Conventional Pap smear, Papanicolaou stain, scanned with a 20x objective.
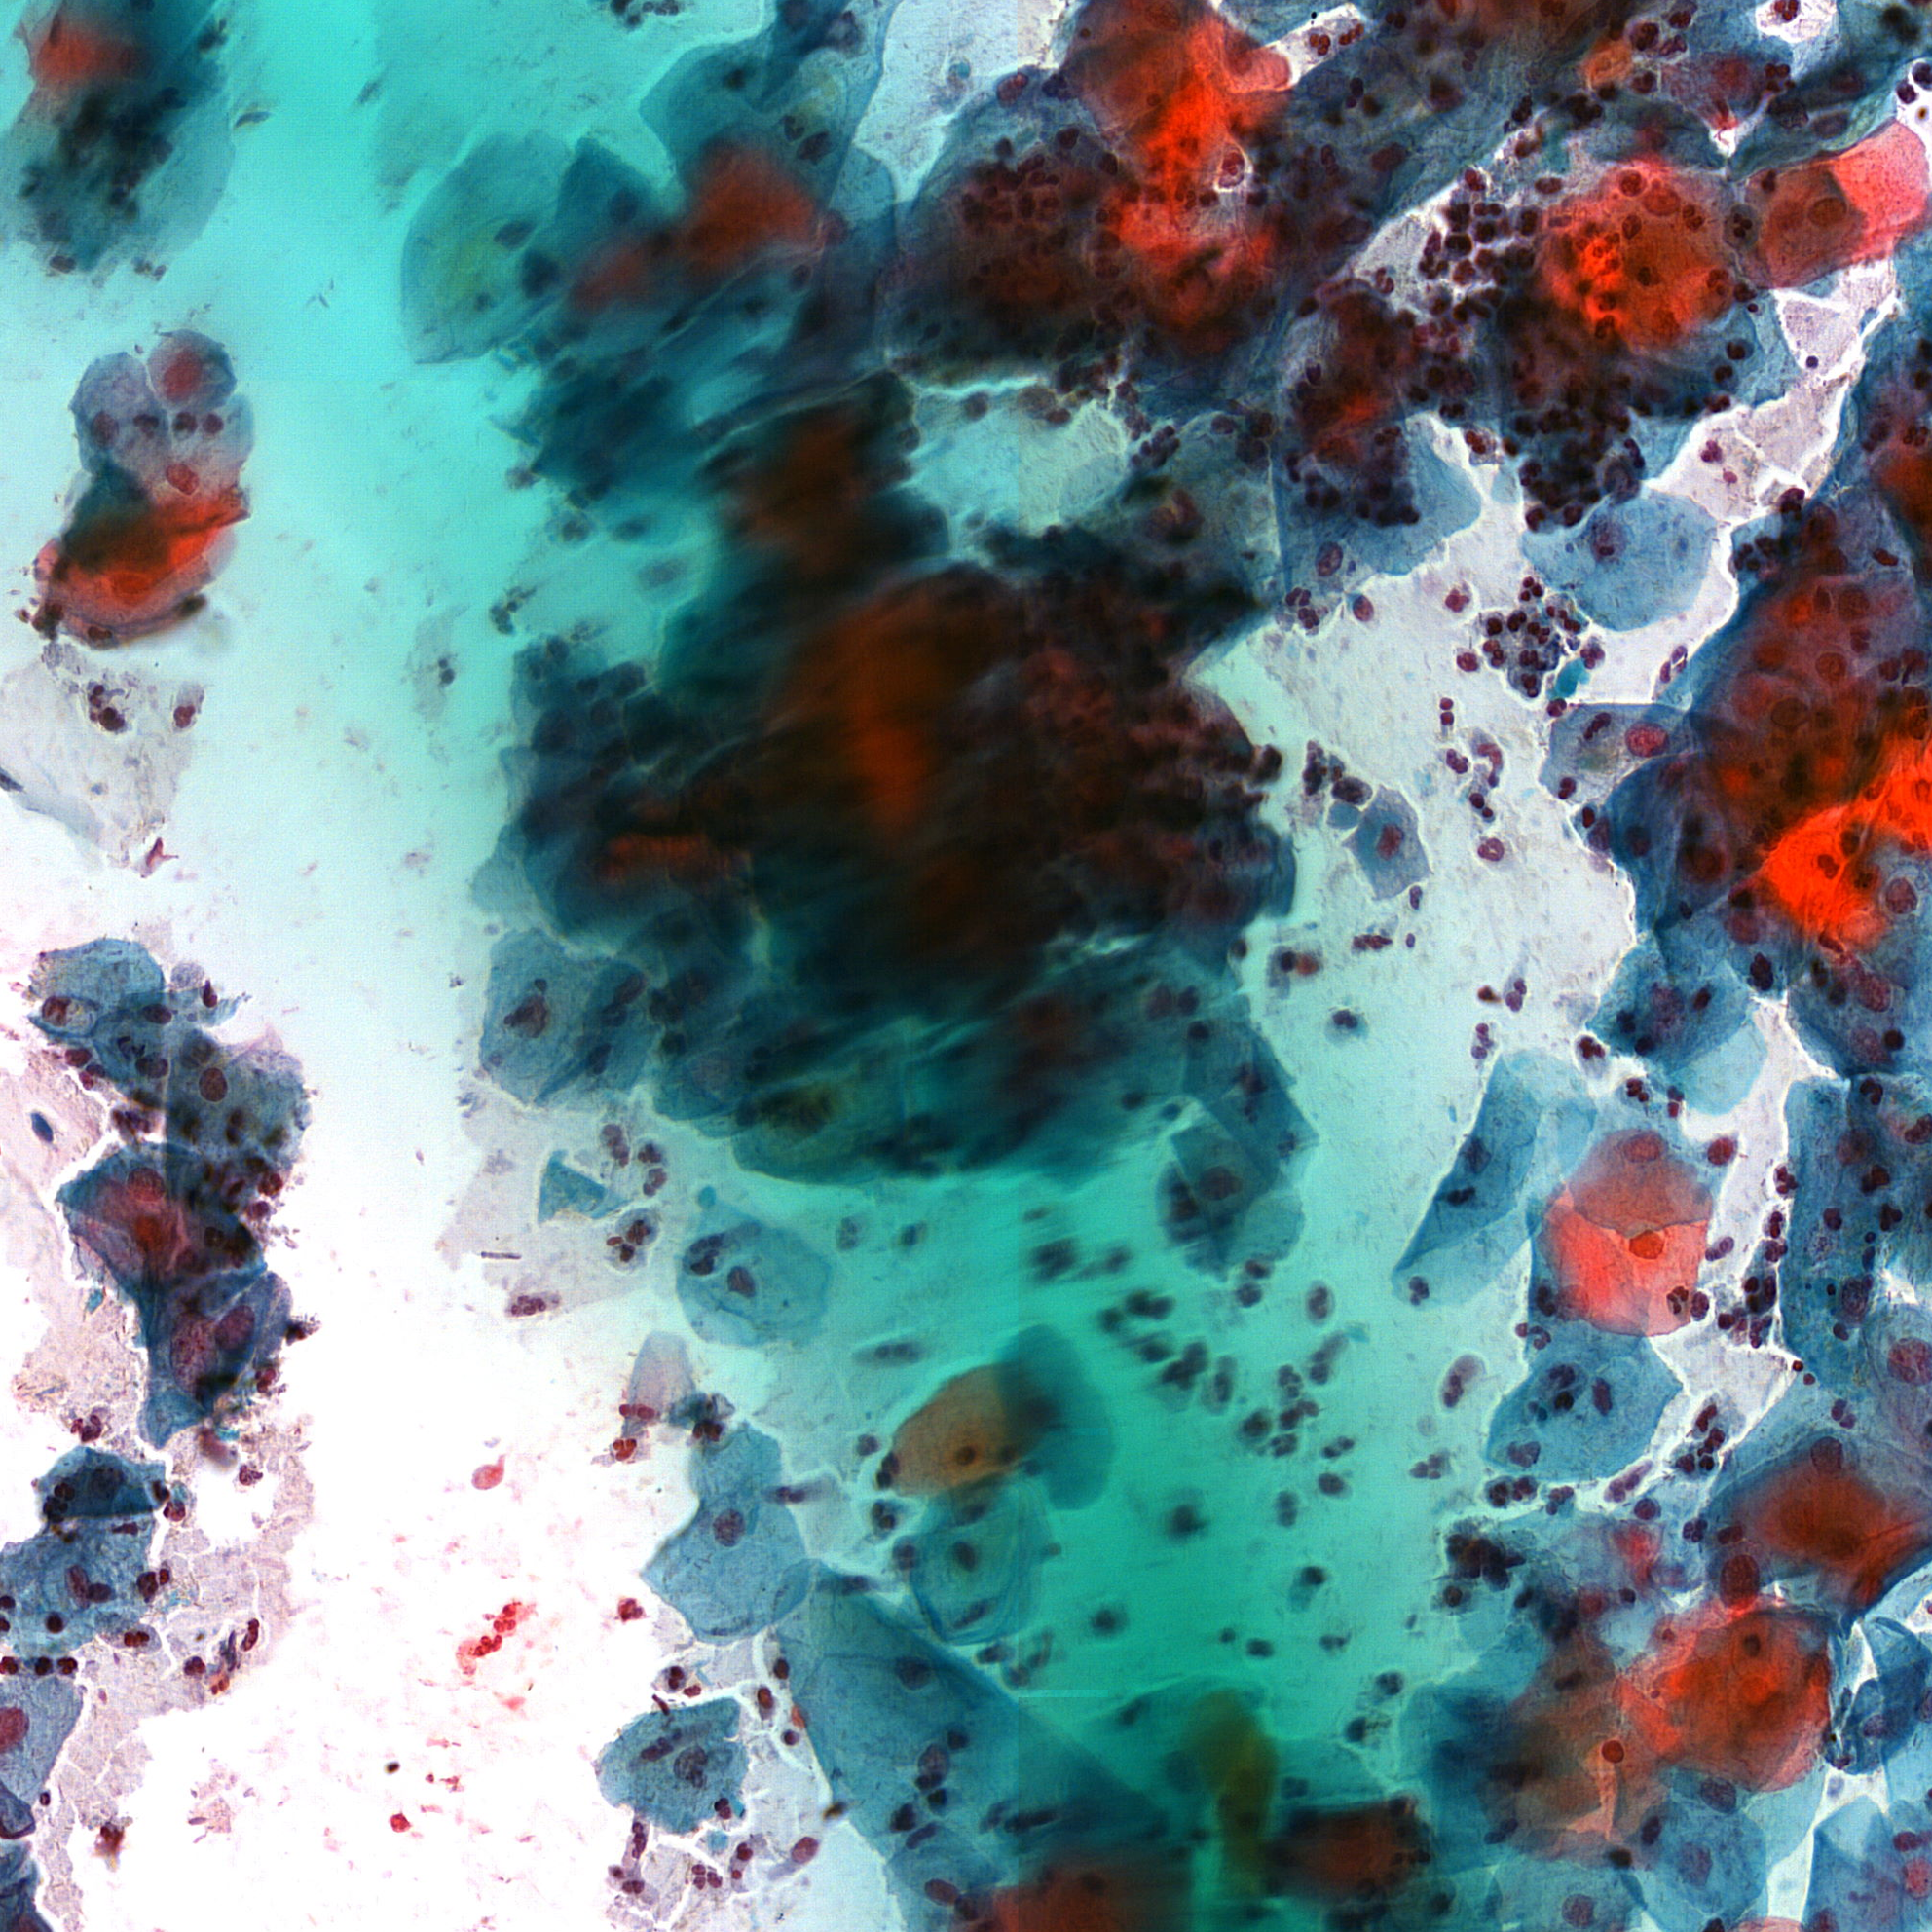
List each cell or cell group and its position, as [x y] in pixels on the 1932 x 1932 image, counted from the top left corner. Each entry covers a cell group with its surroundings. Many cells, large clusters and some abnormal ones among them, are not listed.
1. Negative for intraepithelial lesion or malignancy (NILM): [1677 1010]
2. Negative for intraepithelial lesion or malignancy (NILM): [1818 1480]
3. Negative for intraepithelial lesion or malignancy (NILM): [676 1762]